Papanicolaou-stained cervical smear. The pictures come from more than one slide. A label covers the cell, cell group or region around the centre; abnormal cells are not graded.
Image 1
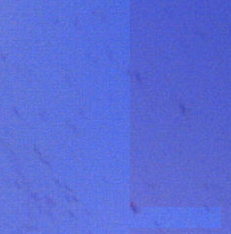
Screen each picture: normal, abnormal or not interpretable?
Read as not interpretable.
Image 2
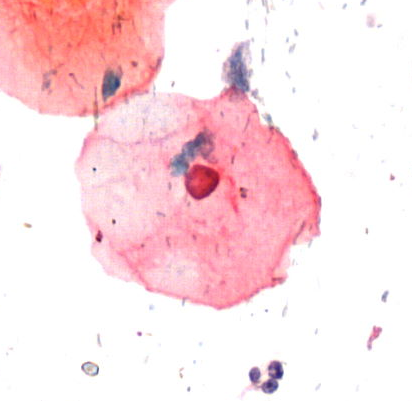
Read as no epithelial abnormality (NILM).
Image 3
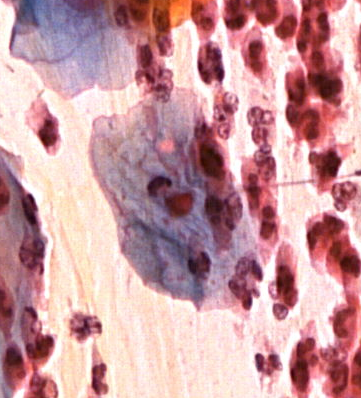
Seen here: no epithelial abnormality (NILM).
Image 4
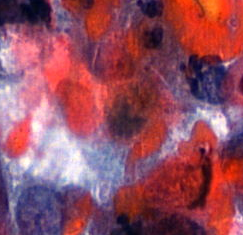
Seen here: abnormal epithelial cells.
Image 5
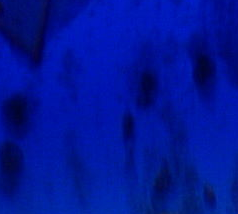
Classified as not interpretable.
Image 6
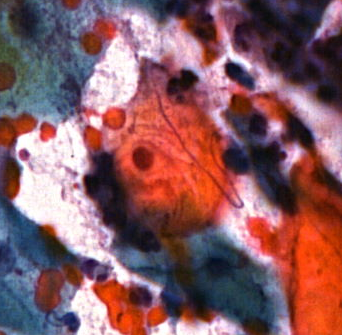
No epithelial abnormality (NILM).
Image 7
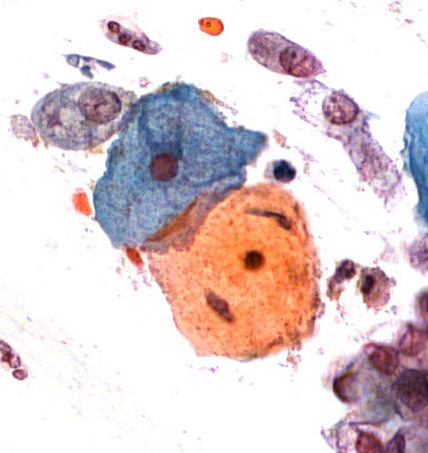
No epithelial abnormality (NILM).
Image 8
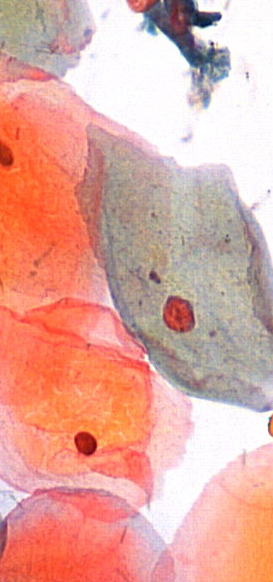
Read as no epithelial abnormality (NILM).